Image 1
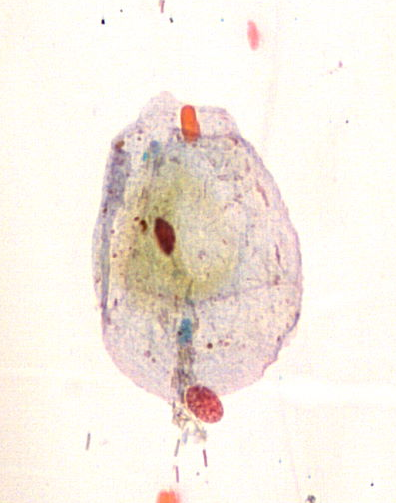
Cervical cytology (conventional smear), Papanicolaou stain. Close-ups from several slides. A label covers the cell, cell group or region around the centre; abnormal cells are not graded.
Screening result: no epithelial abnormality (NILM)
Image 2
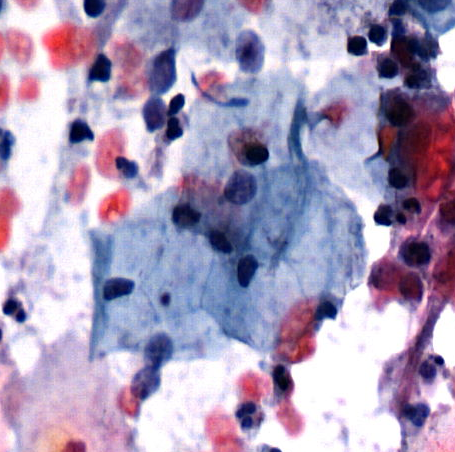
Screening result: no epithelial abnormality (NILM)
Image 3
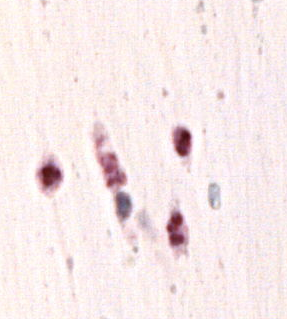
Screening result: not suitable for evaluation
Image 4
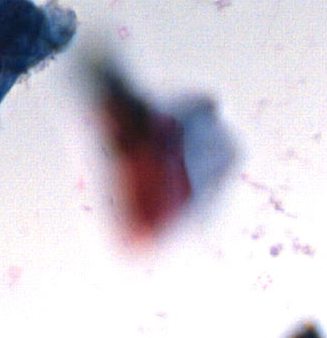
Screening result: not suitable for evaluation
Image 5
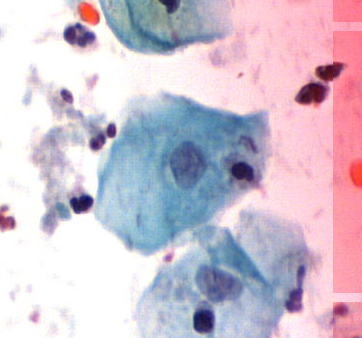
Screening result: no epithelial abnormality (NILM)